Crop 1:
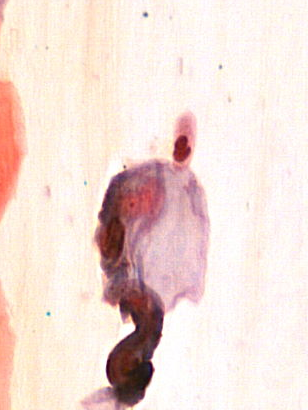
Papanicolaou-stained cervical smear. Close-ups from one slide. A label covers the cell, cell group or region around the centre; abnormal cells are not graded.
Screening result: negative for intraepithelial lesion or malignancy (NILM)
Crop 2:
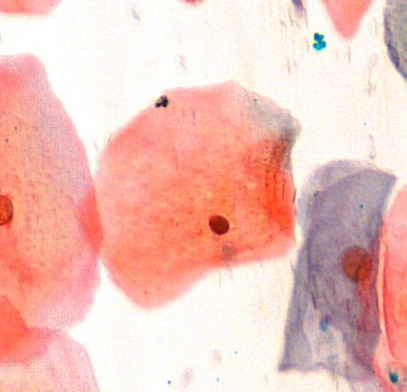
Screening result: negative for intraepithelial lesion or malignancy (NILM)
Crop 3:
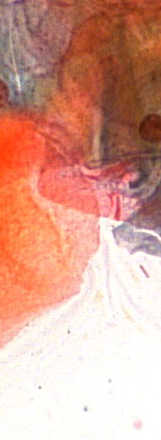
Screening result: not interpretable
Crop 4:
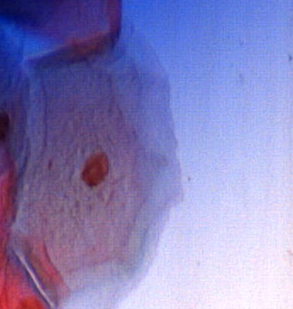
Screening result: negative for intraepithelial lesion or malignancy (NILM)
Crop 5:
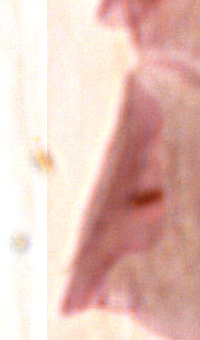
Screening result: not interpretable
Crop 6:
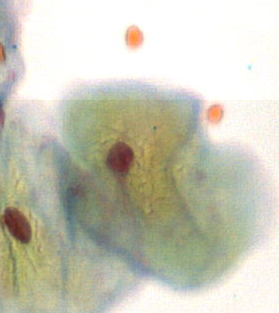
Screening result: negative for intraepithelial lesion or malignancy (NILM)